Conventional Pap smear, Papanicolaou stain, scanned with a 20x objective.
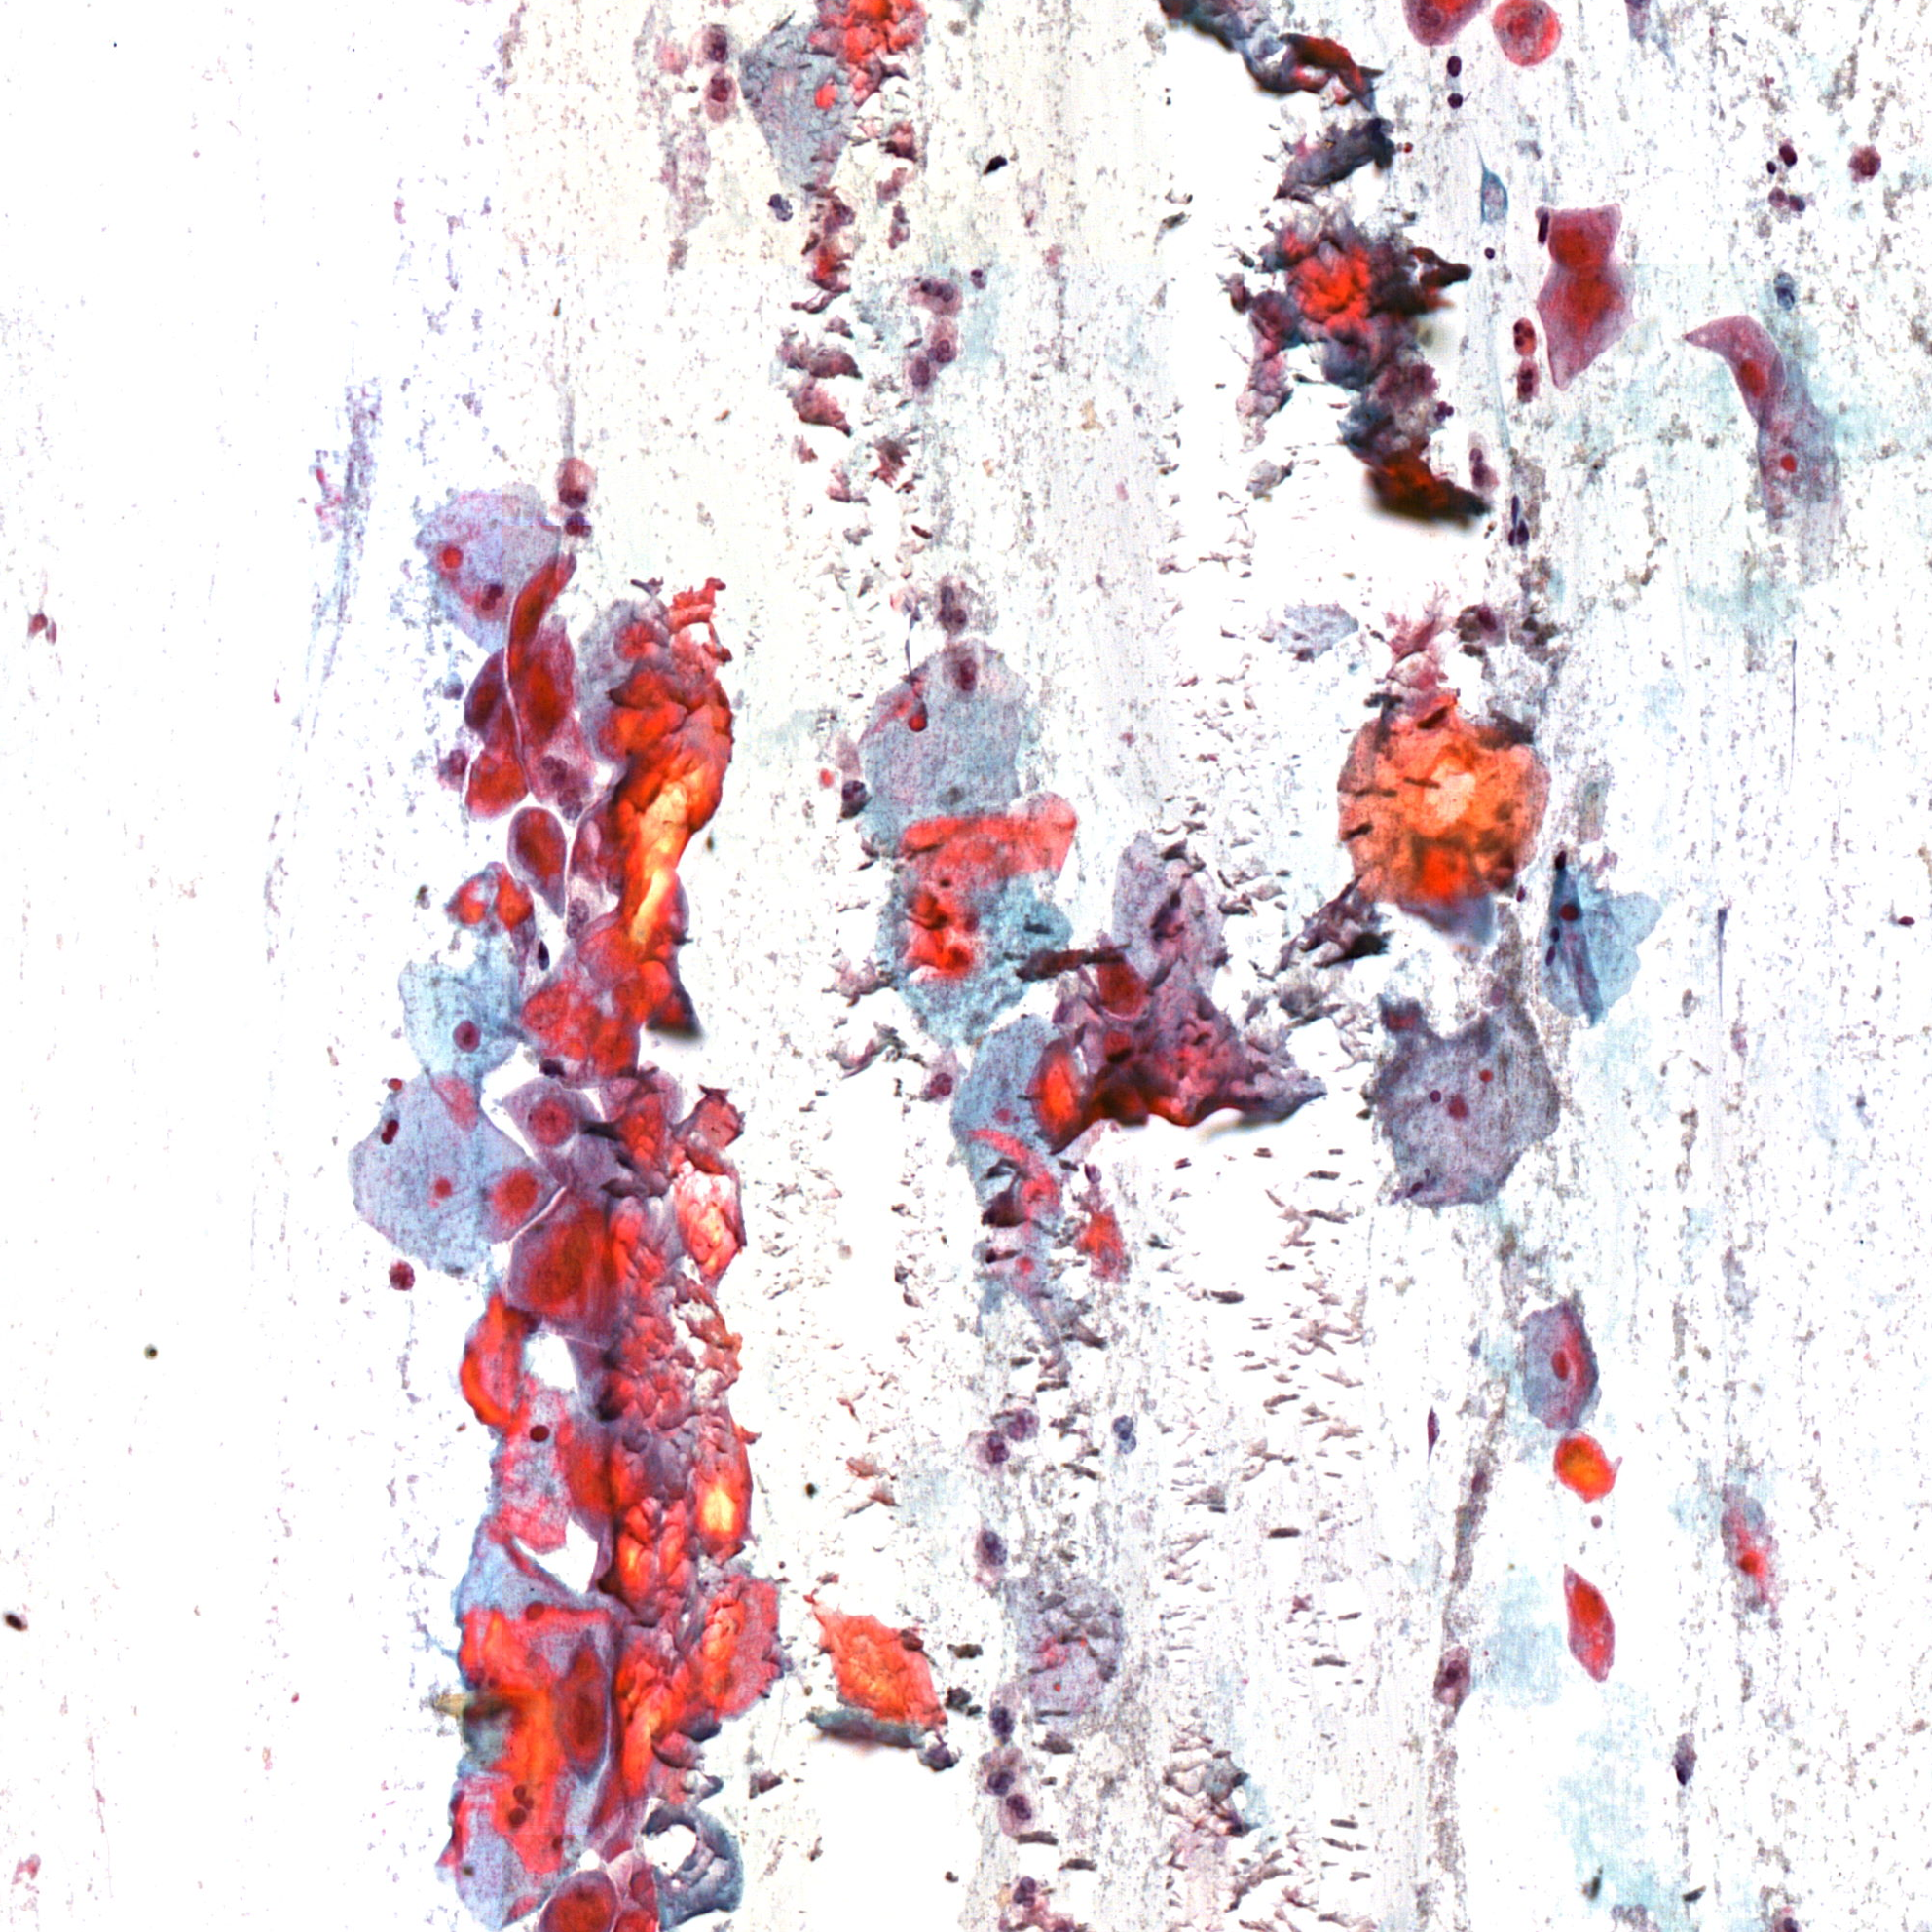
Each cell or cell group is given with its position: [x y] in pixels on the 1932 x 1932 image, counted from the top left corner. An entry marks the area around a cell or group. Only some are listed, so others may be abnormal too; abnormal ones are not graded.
- [1523 24]: not interpretable
- [1584 286]: abnormal epithelial cells
- [1447 799]: not interpretable
- [958 899]: normal cells (NILM)
- [1597 942]: normal cells (NILM)
- [1459 1120]: normal cells (NILM)
- [383 1205]: not interpretable